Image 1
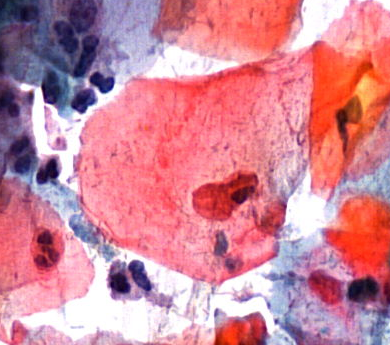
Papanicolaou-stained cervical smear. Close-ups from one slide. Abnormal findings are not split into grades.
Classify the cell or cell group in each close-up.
Classified as negative for intraepithelial lesion or malignancy (NILM).
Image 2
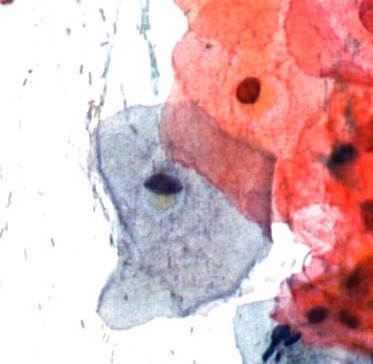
Interpretation: negative for intraepithelial lesion or malignancy (NILM).